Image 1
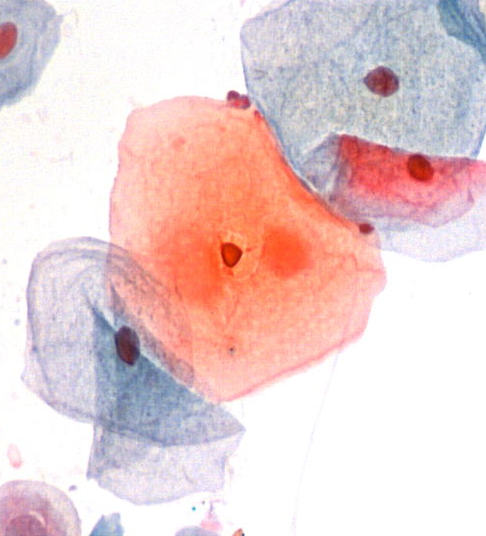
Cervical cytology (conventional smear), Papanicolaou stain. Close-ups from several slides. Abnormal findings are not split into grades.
Screening result: normal cells (NILM)
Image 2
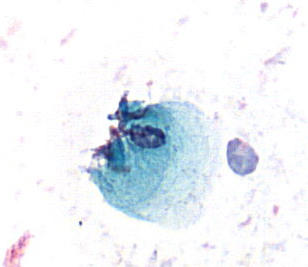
Screening result: normal cells (NILM)
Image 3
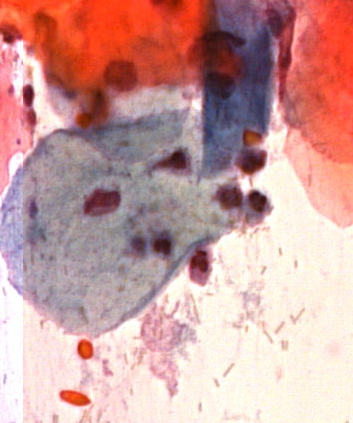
Screening result: normal cells (NILM)
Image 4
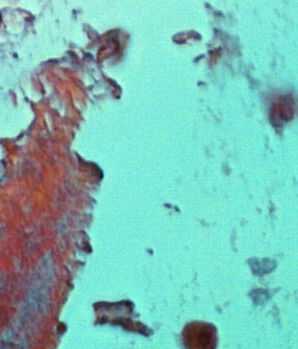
Screening result: not suitable for evaluation
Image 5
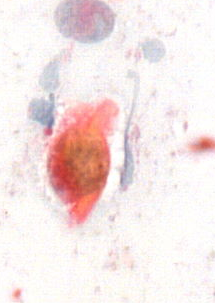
Screening result: not suitable for evaluation
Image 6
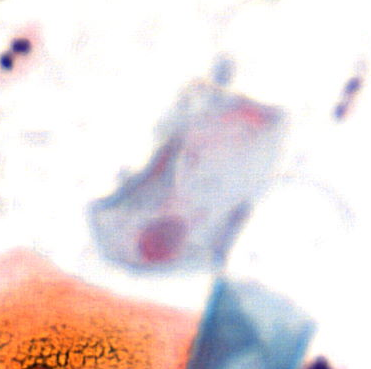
Screening result: not suitable for evaluation